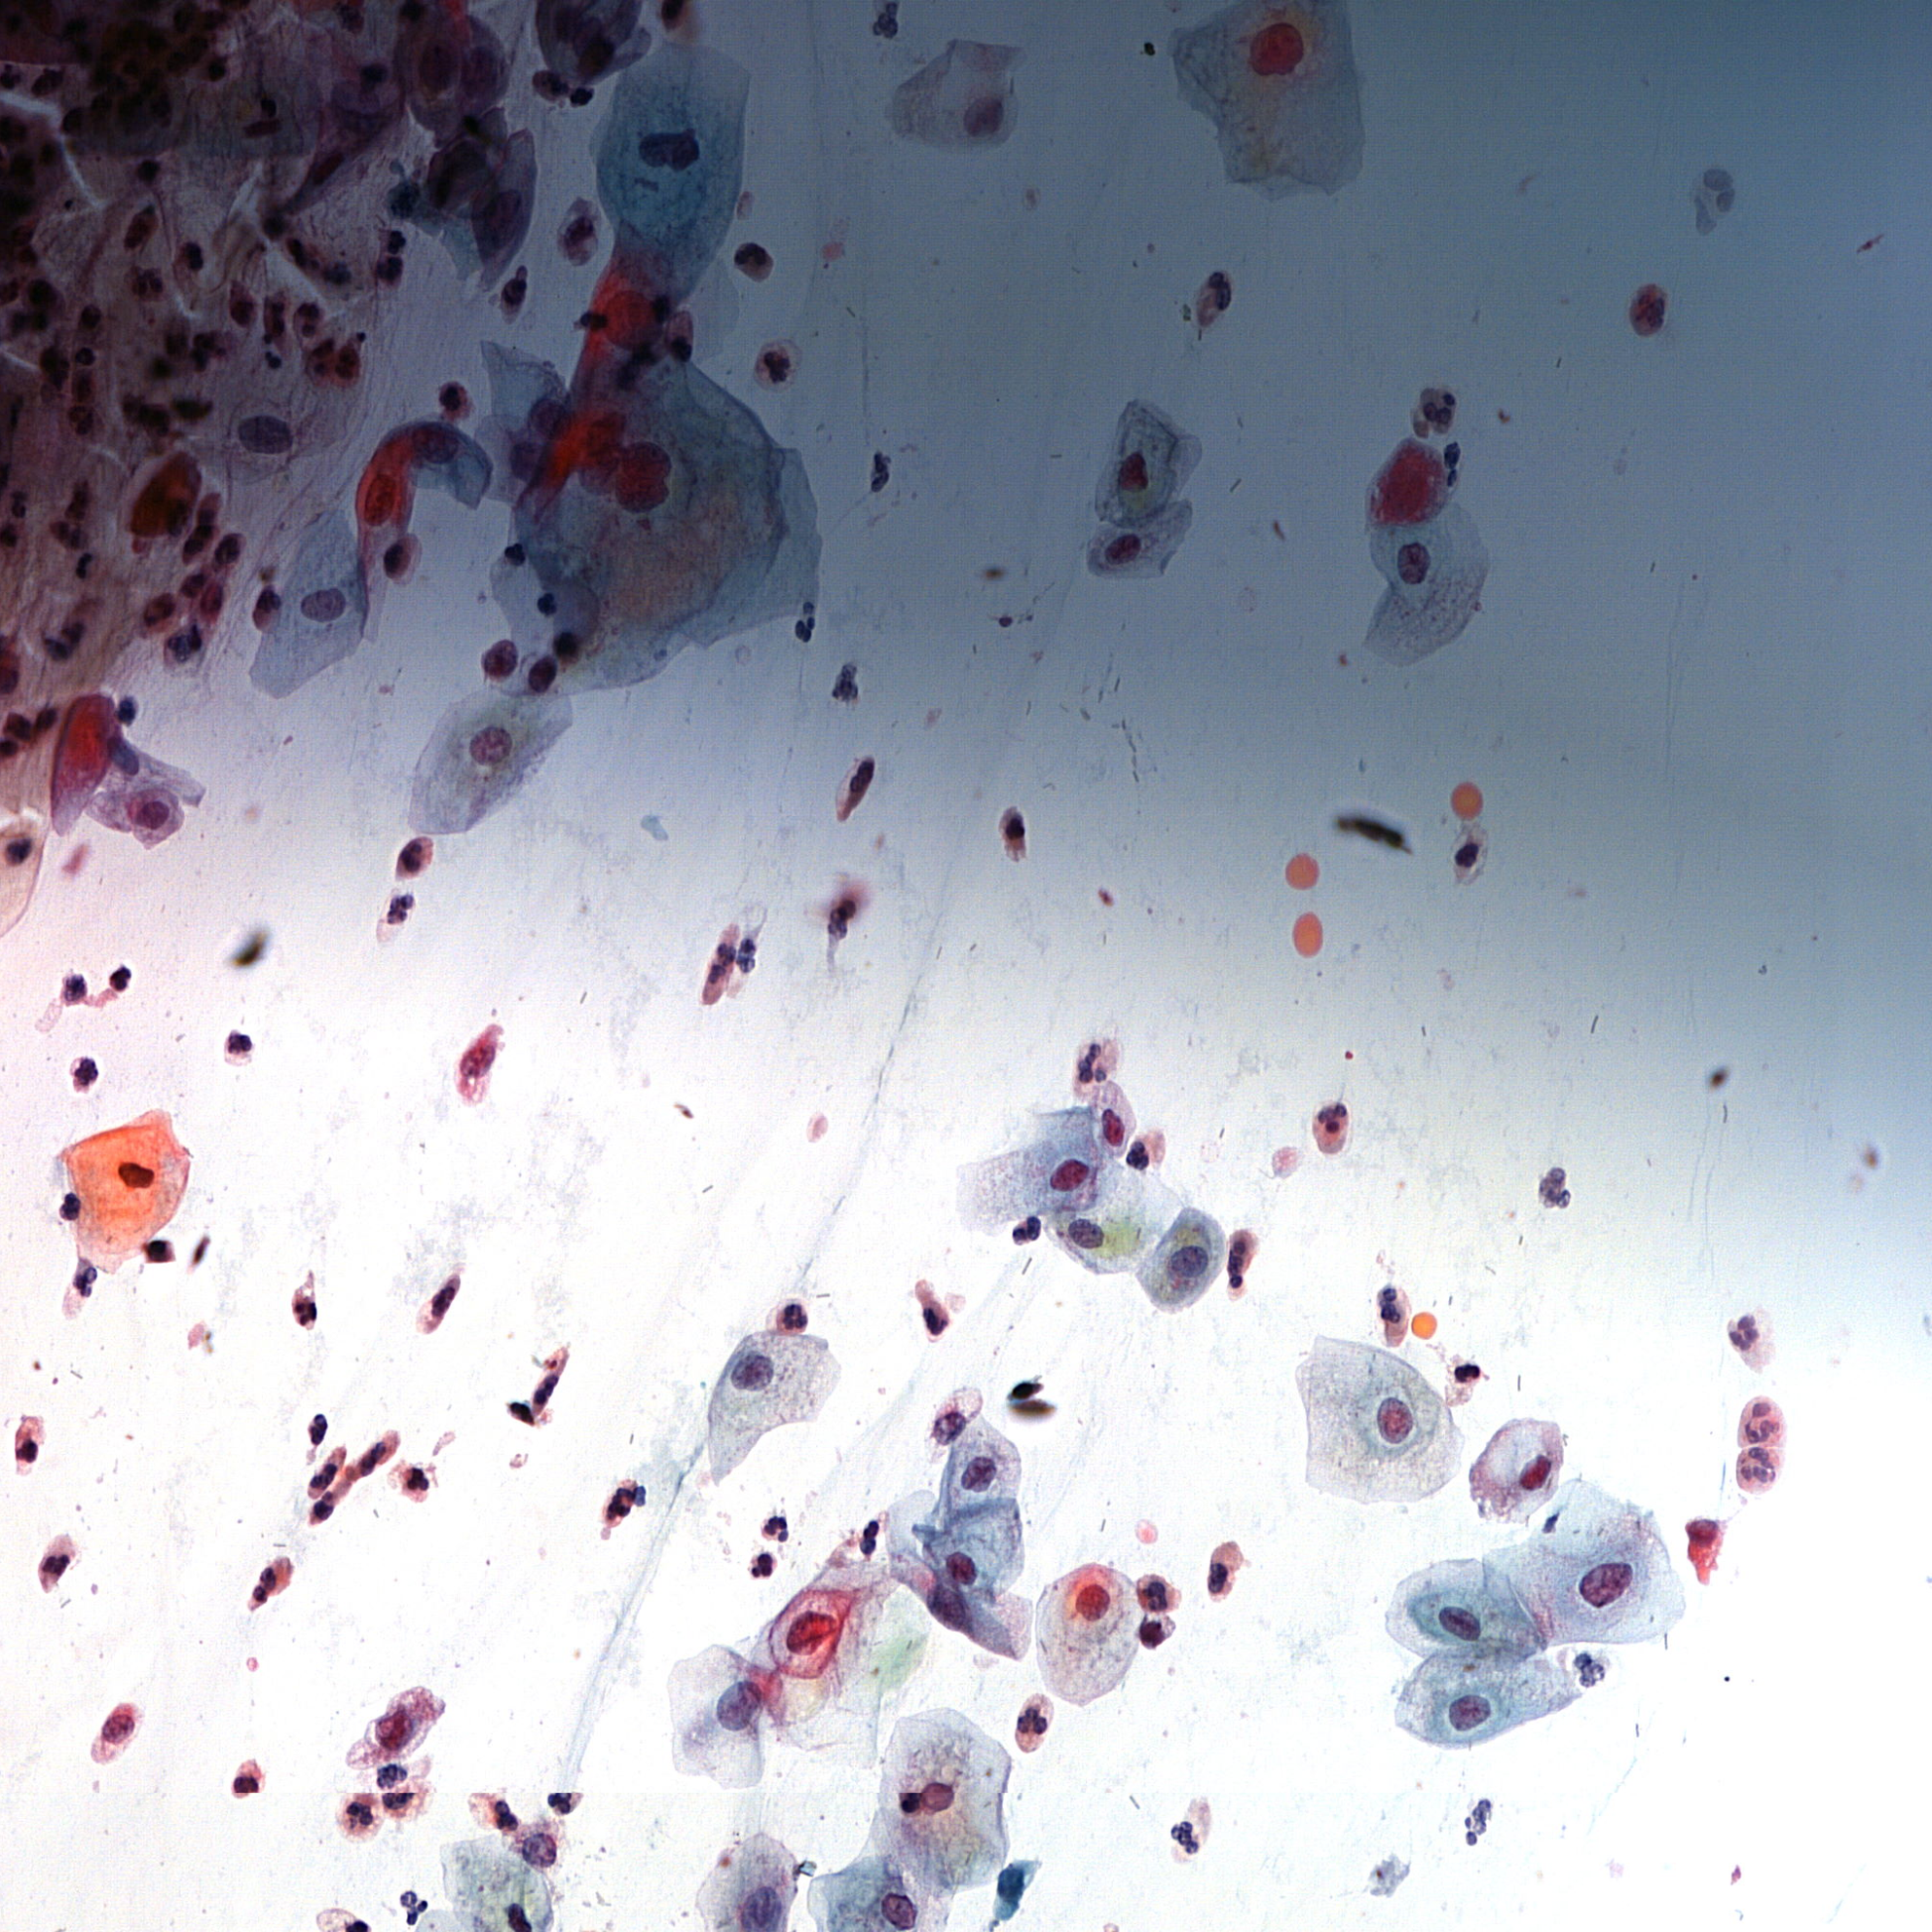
Digitized Pap smear, conventional preparation.
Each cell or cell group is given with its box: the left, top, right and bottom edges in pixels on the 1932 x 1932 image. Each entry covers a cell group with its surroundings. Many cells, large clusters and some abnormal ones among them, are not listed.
1. Abnormal epithelial cells: left=487, top=34, right=787, bottom=292
2. No epithelial abnormality (NILM): left=303, top=565, right=655, bottom=913
3. Abnormal epithelial cells: left=674, top=1465, right=980, bottom=1770